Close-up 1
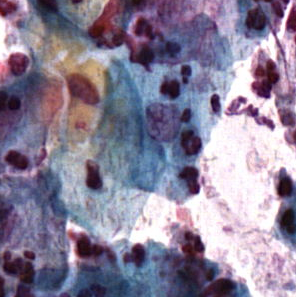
Digitized Pap smear, conventional preparation.
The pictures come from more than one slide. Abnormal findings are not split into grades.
Classified as no epithelial abnormality (NILM).
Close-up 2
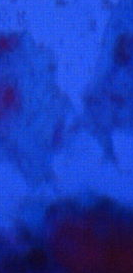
Interpretation: not interpretable.
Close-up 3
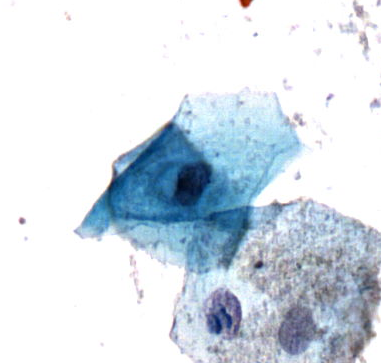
Seen here: no epithelial abnormality (NILM).
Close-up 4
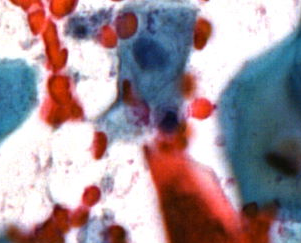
Read as no epithelial abnormality (NILM).
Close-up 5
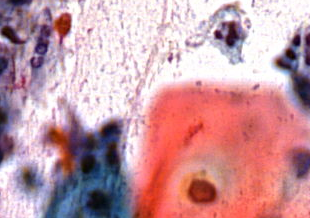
Not interpretable.
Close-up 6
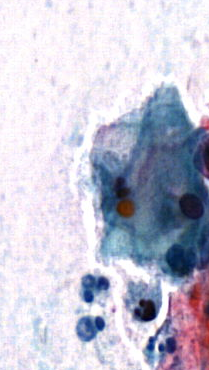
Not interpretable.